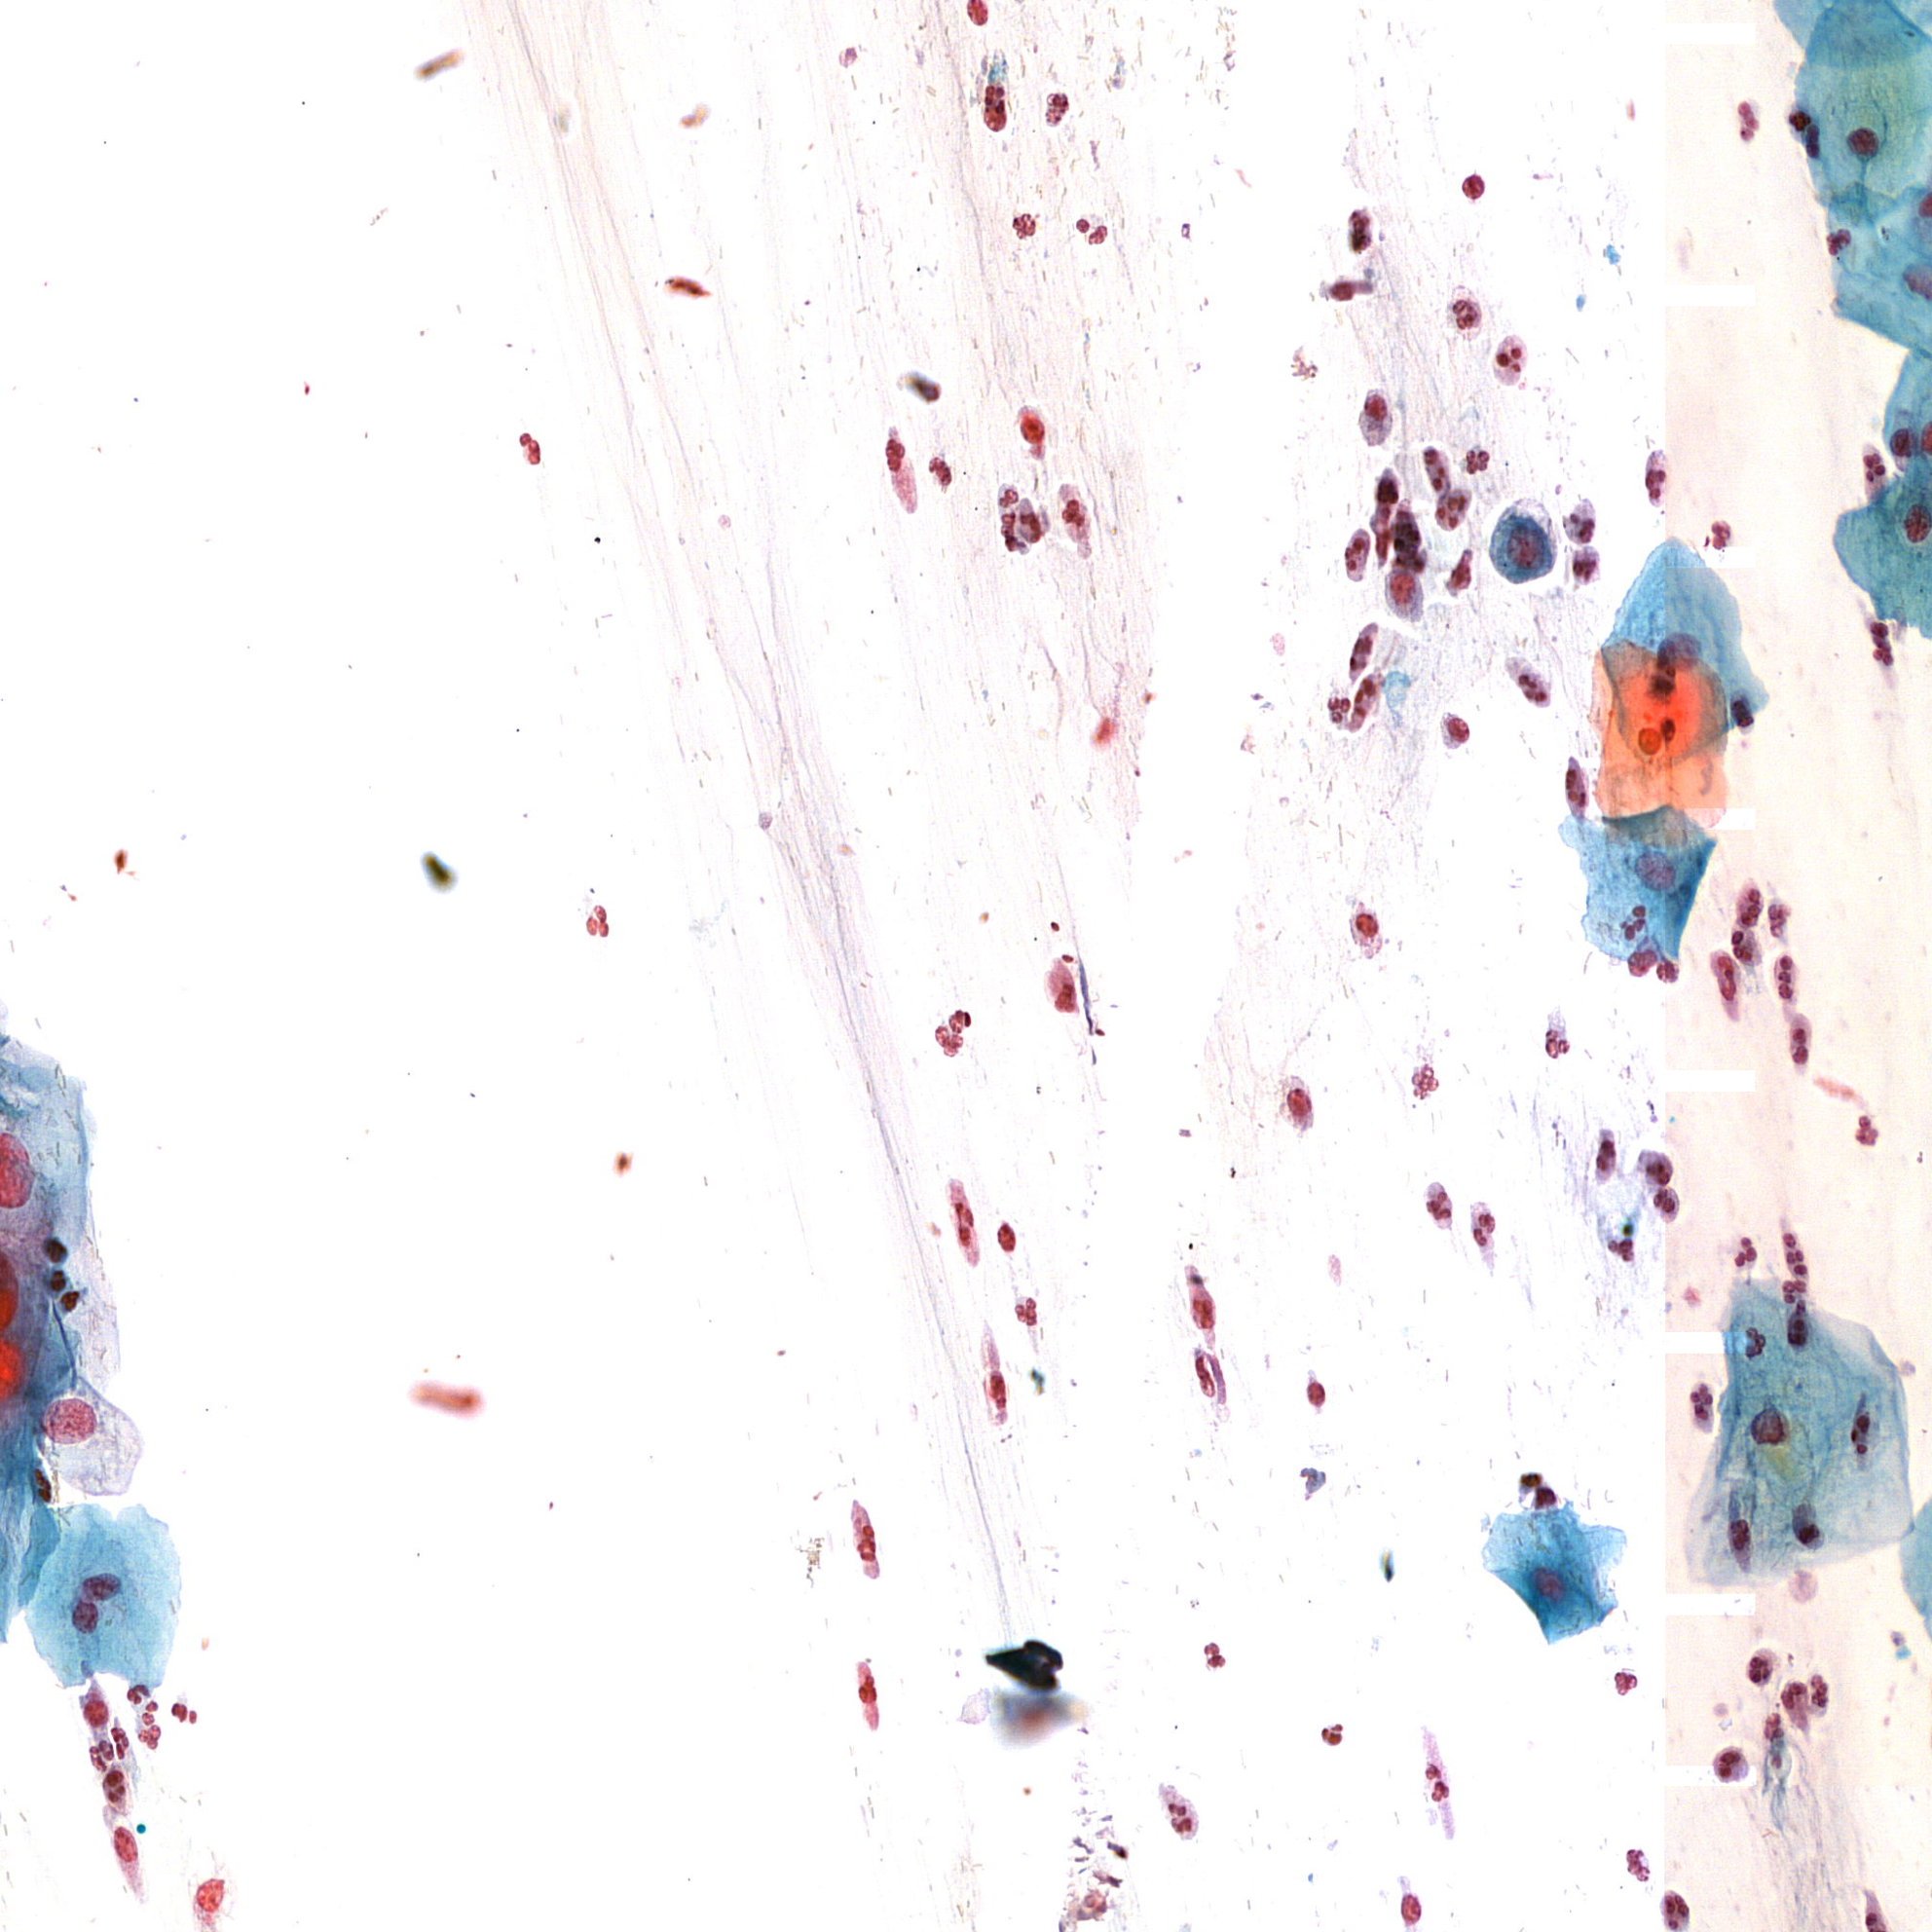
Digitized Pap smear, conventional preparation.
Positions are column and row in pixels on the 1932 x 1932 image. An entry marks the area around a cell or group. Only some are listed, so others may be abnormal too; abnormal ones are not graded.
Normal cells (NILM): column 1861, row 222; column 1889, row 528; column 1641, row 889; column 1791, row 1406; column 1549, row 1569